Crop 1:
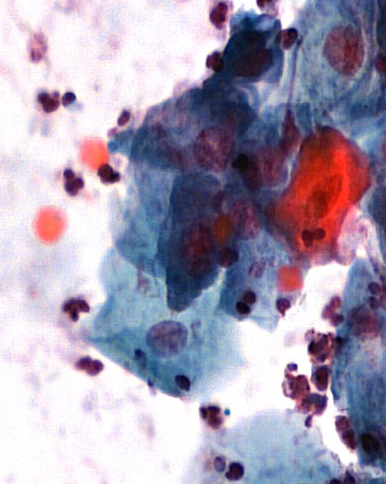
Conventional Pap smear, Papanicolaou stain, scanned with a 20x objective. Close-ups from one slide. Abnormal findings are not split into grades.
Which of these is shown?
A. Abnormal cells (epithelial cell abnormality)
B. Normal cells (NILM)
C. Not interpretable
A. Abnormal cells (epithelial cell abnormality)
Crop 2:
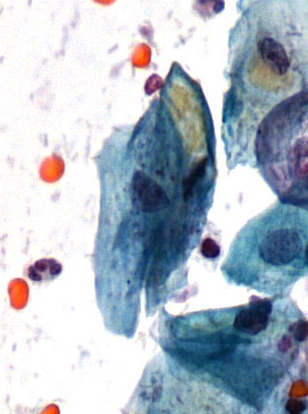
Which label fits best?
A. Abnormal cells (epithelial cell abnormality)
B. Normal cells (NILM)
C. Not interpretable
A. Abnormal cells (epithelial cell abnormality)